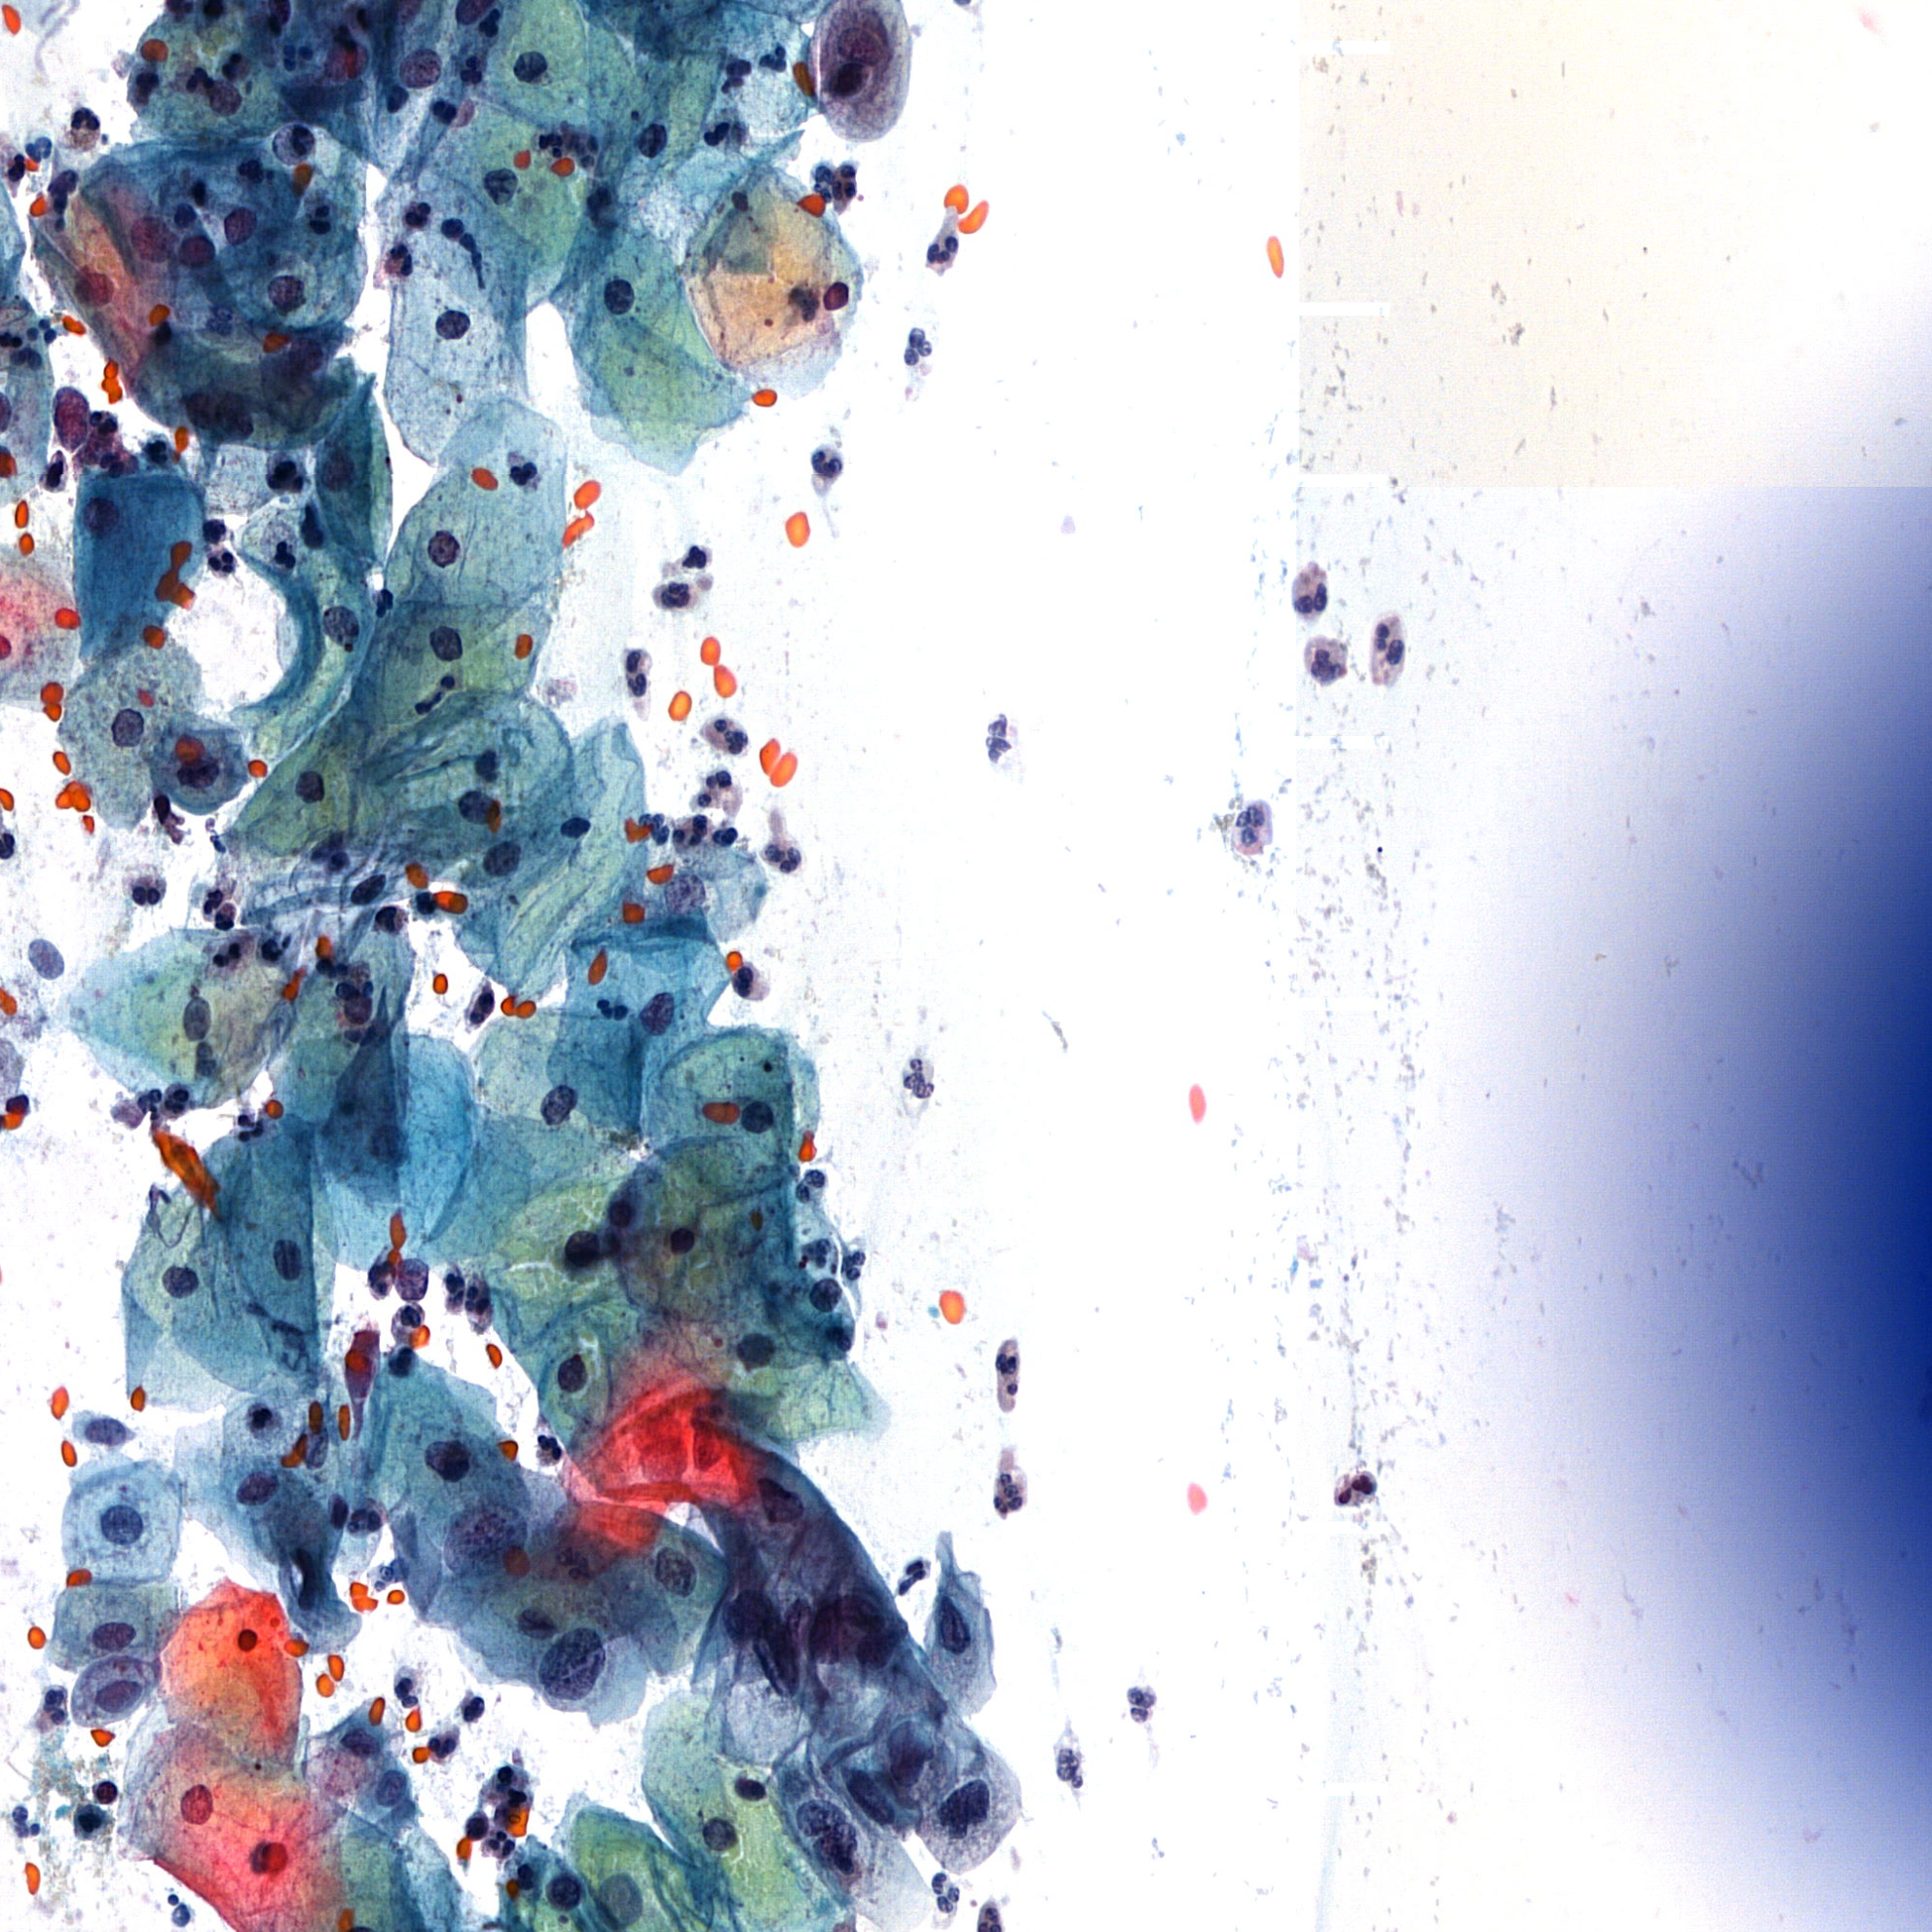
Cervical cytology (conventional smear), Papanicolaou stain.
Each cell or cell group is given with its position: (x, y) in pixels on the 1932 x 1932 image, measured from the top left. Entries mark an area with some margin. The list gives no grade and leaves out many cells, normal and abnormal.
1. Normal, NILM: (713, 28)
2. Normal, NILM: (598, 116)
3. Normal, NILM: (580, 1873)